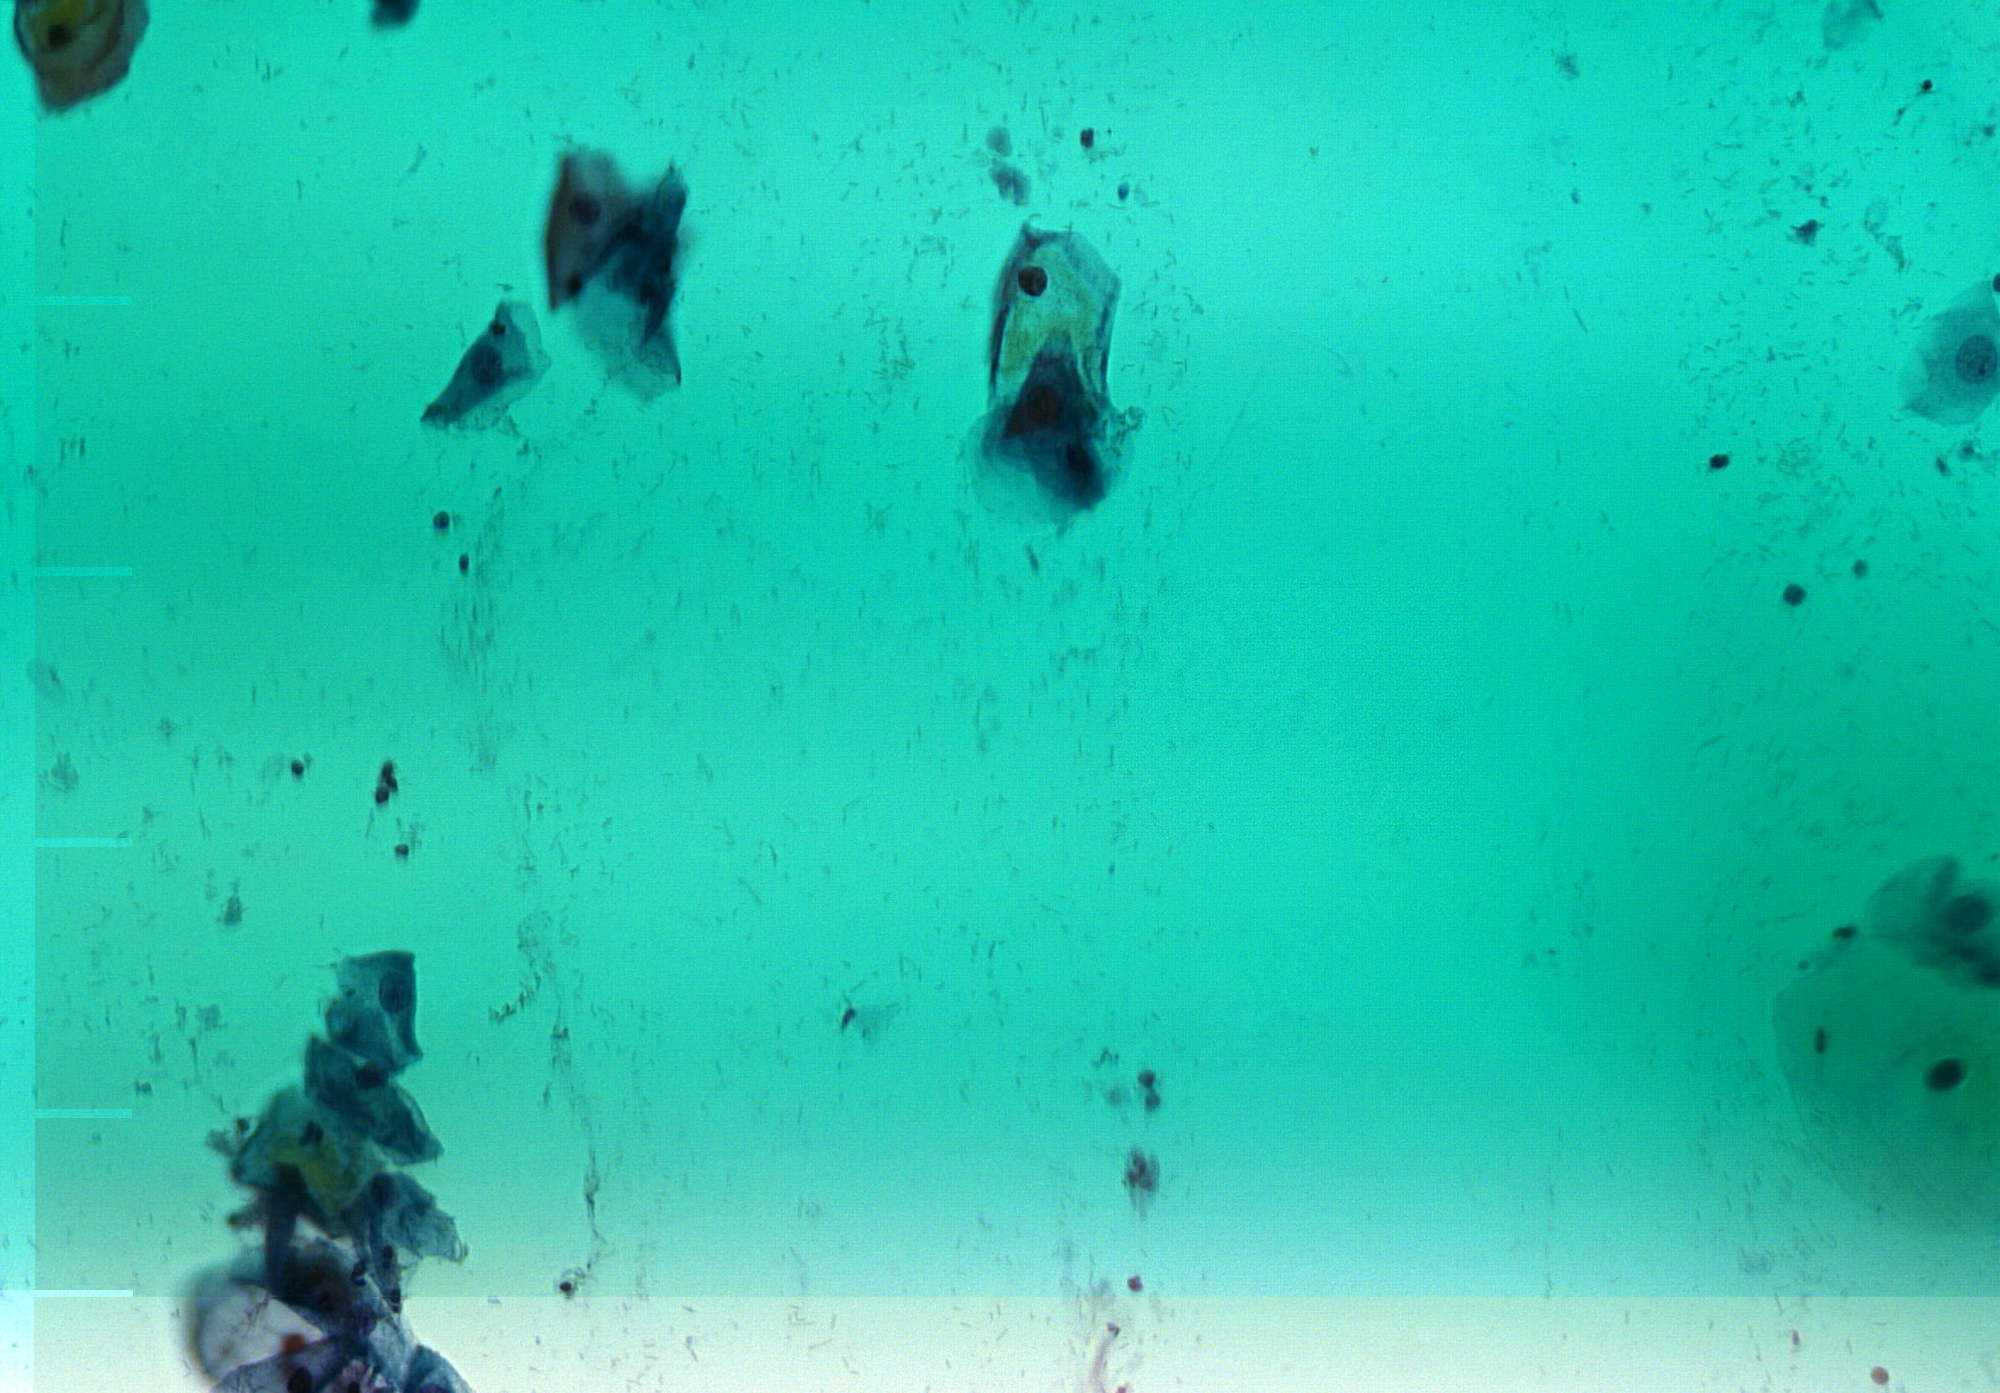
Digitized Pap smear, conventional preparation.
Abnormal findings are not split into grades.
Screening result: unsuitable for assessment